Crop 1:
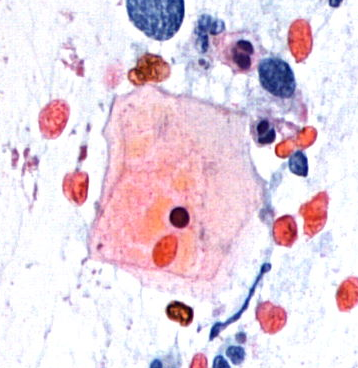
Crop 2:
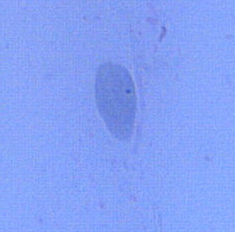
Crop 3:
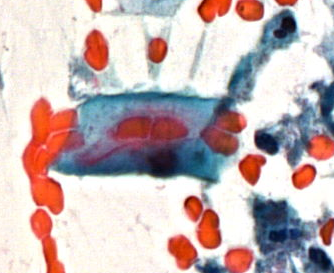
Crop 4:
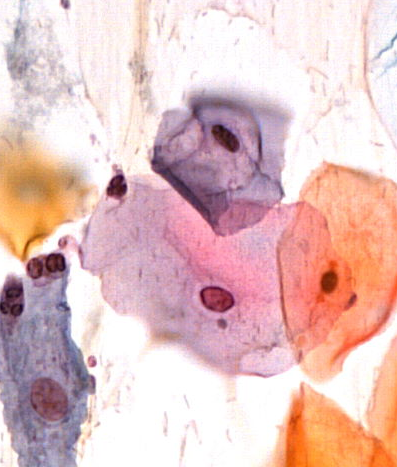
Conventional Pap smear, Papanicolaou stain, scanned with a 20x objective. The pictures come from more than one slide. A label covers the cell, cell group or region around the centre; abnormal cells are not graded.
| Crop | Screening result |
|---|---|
| 1 | no epithelial abnormality (NILM) |
| 2 | unsuitable for assessment |
| 3 | abnormal epithelial cells |
| 4 | no epithelial abnormality (NILM) |